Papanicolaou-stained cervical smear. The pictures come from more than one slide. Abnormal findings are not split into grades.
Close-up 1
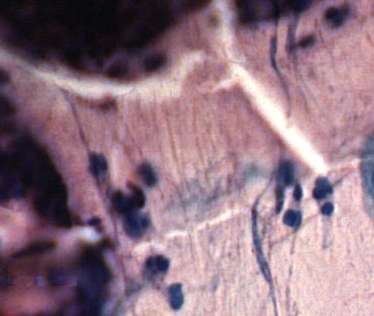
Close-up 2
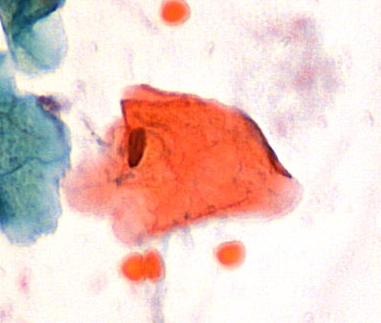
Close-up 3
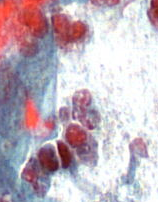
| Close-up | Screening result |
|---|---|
| 1 | not suitable for evaluation |
| 2 | negative for intraepithelial lesion or malignancy (NILM) |
| 3 | not suitable for evaluation |